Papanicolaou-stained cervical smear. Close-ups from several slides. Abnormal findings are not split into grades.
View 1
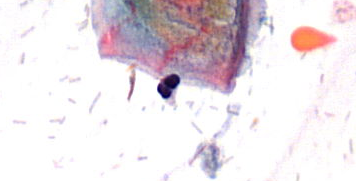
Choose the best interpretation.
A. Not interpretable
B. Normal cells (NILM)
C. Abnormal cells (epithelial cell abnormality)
A. Not interpretable
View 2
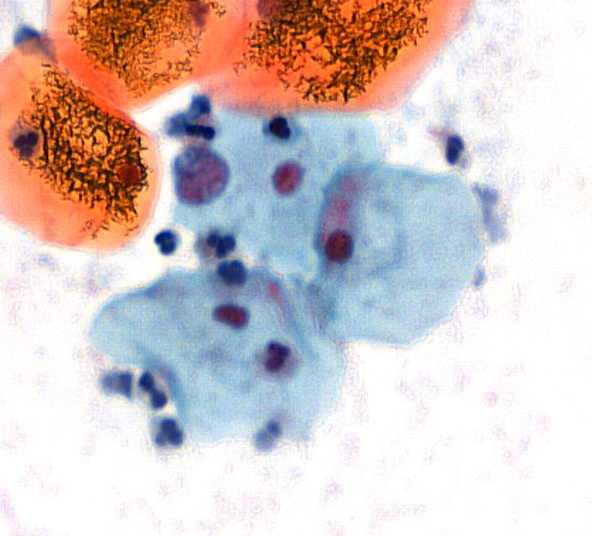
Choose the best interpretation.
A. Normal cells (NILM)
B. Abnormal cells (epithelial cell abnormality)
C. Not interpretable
C. Not interpretable
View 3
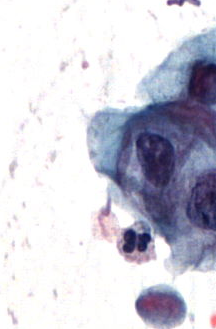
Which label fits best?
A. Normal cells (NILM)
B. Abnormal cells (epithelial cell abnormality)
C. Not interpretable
B. Abnormal cells (epithelial cell abnormality)